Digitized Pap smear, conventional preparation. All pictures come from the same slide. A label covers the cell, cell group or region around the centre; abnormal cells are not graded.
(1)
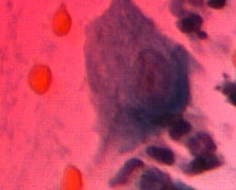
Abnormal cells (epithelial cell abnormality).
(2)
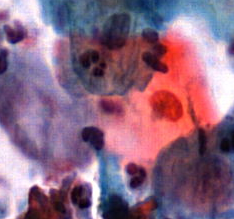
Interpretation: negative for intraepithelial lesion or malignancy (NILM).
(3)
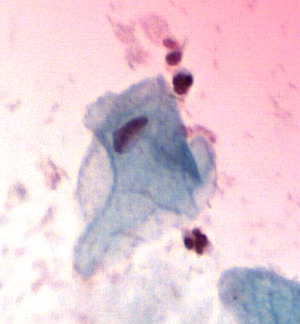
Seen here: negative for intraepithelial lesion or malignancy (NILM).